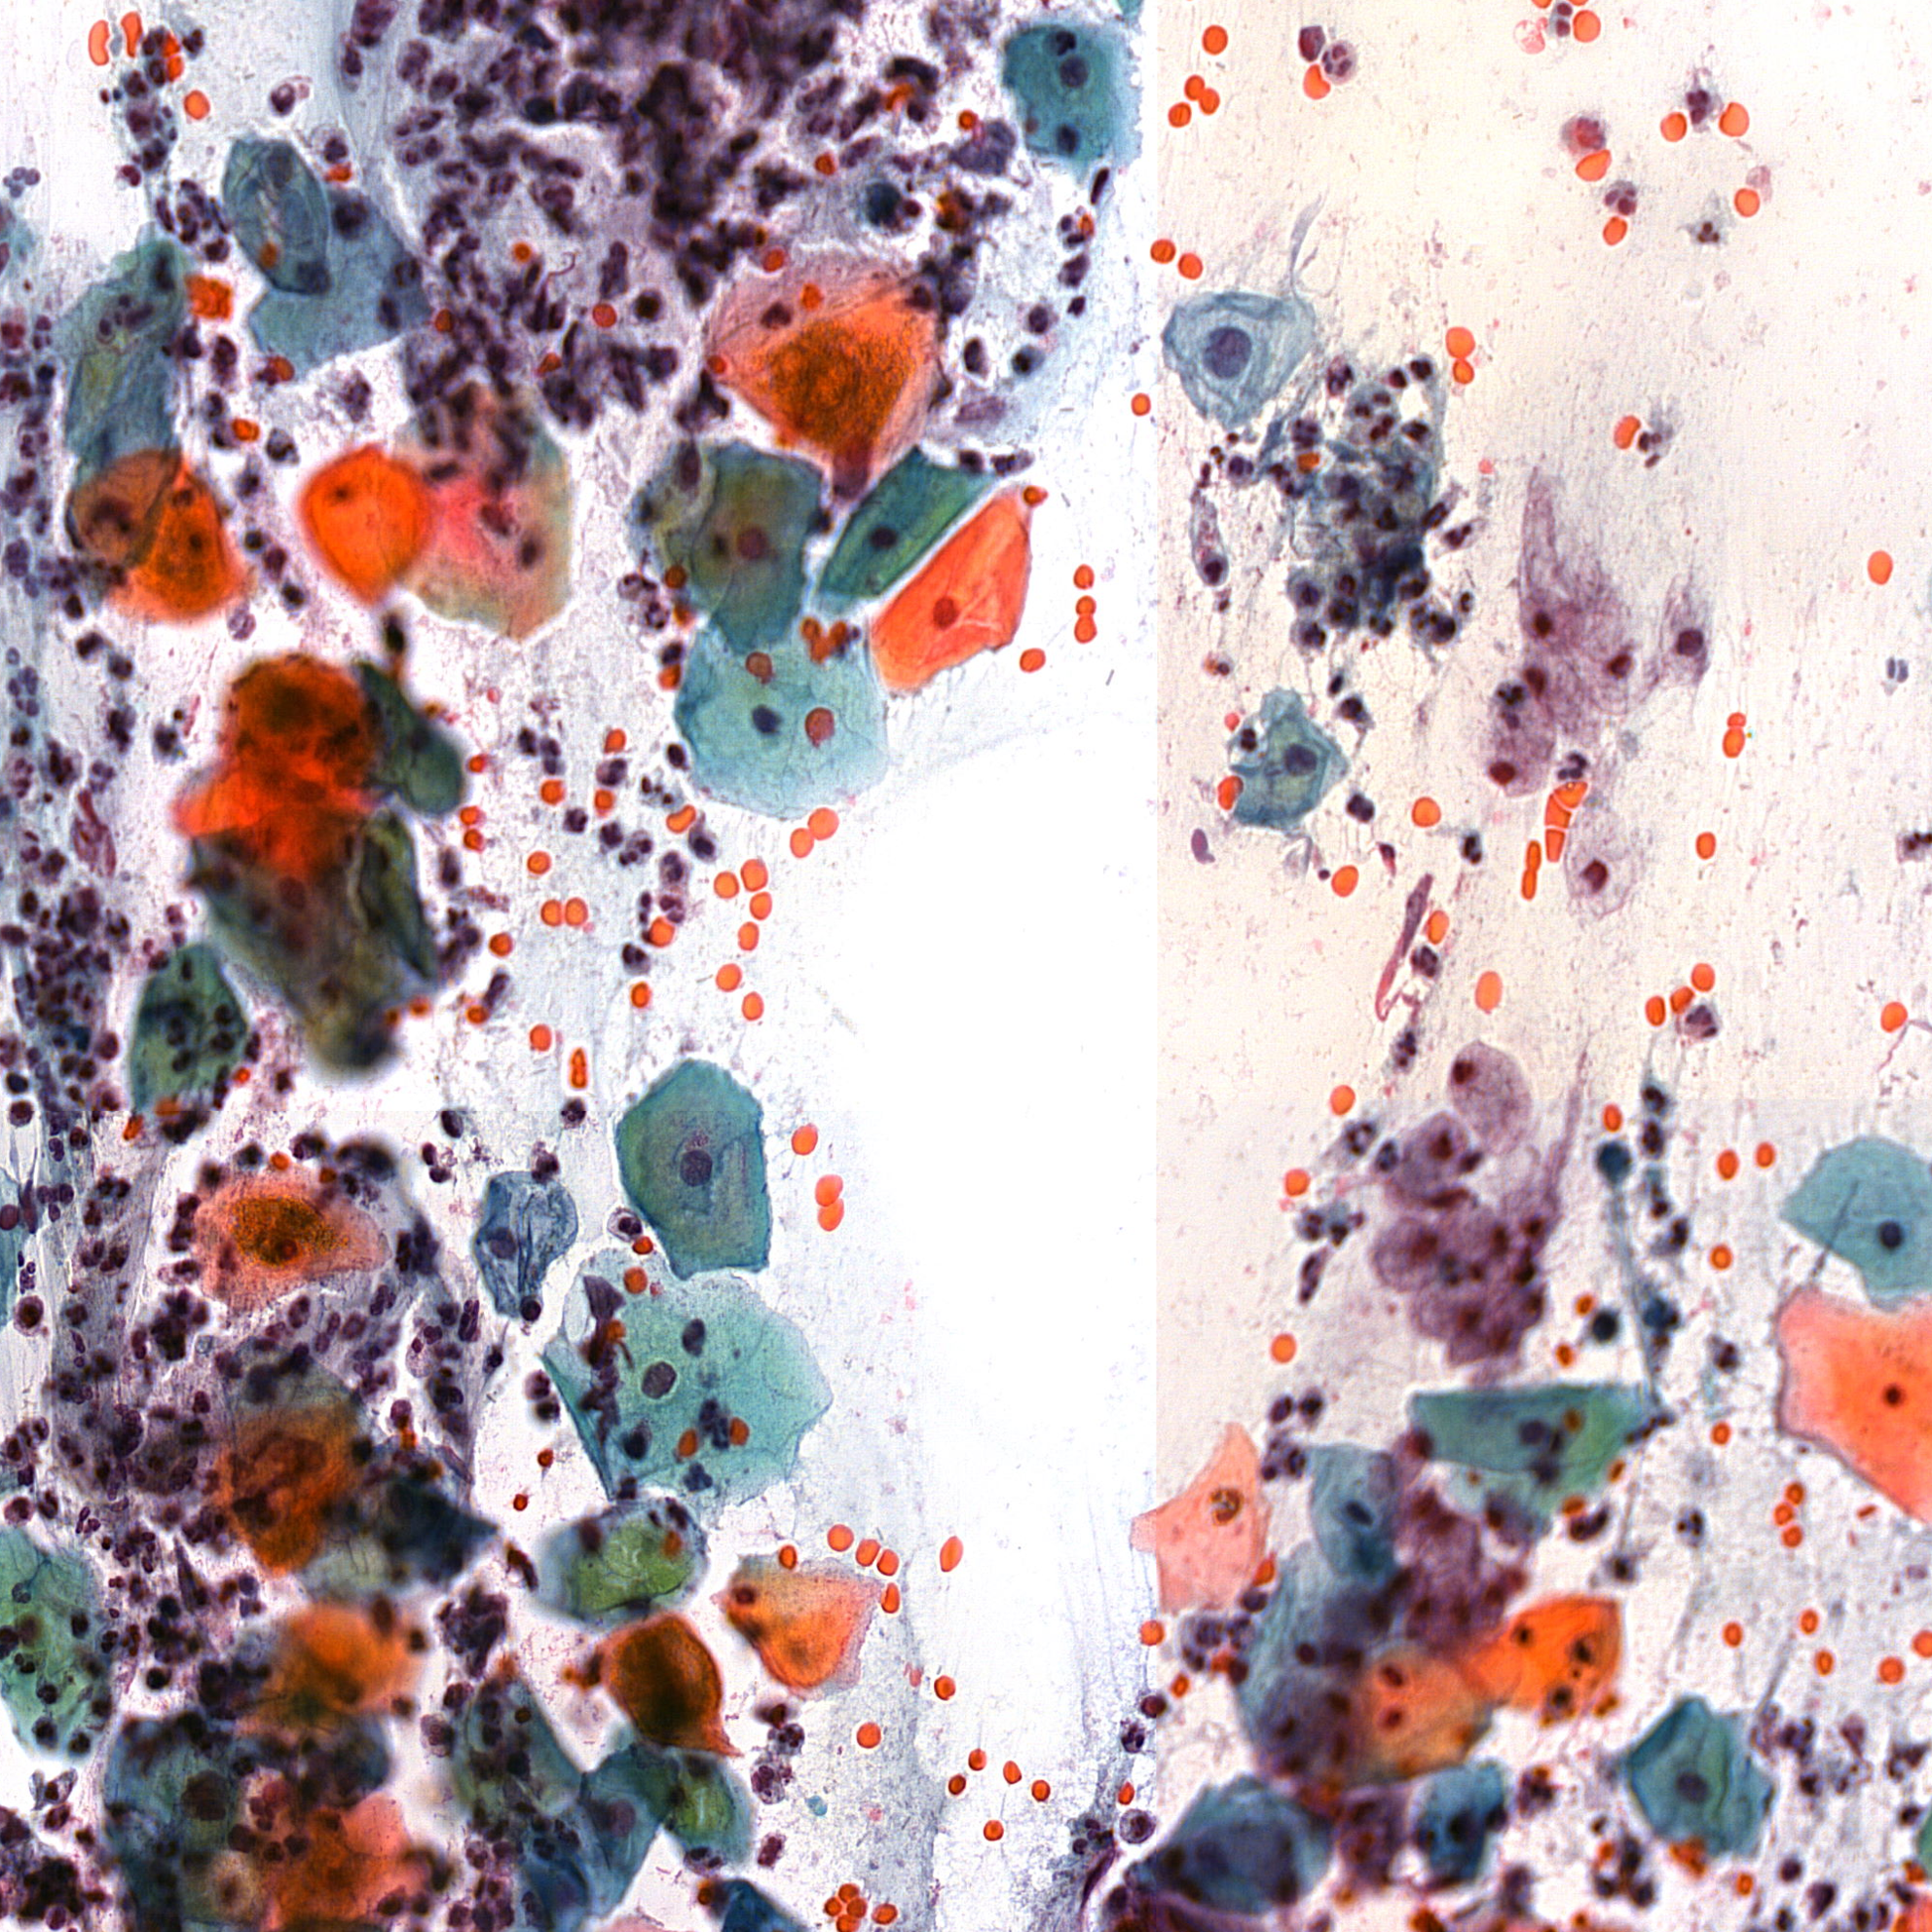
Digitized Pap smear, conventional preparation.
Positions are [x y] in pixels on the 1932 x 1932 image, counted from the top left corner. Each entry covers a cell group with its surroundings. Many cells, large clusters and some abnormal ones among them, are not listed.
- [1066 100]: normal cells (NILM)
- [1233 363]: abnormal epithelial cells
- [177 516]: normal cells (NILM)
- [777 708]: normal cells (NILM)
- [1859 1217]: normal cells (NILM)
- [527 1244]: normal cells (NILM)
- [1843 1408]: normal cells (NILM)
- [1527 1435]: normal cells (NILM)
- [1693 1775]: normal cells (NILM)